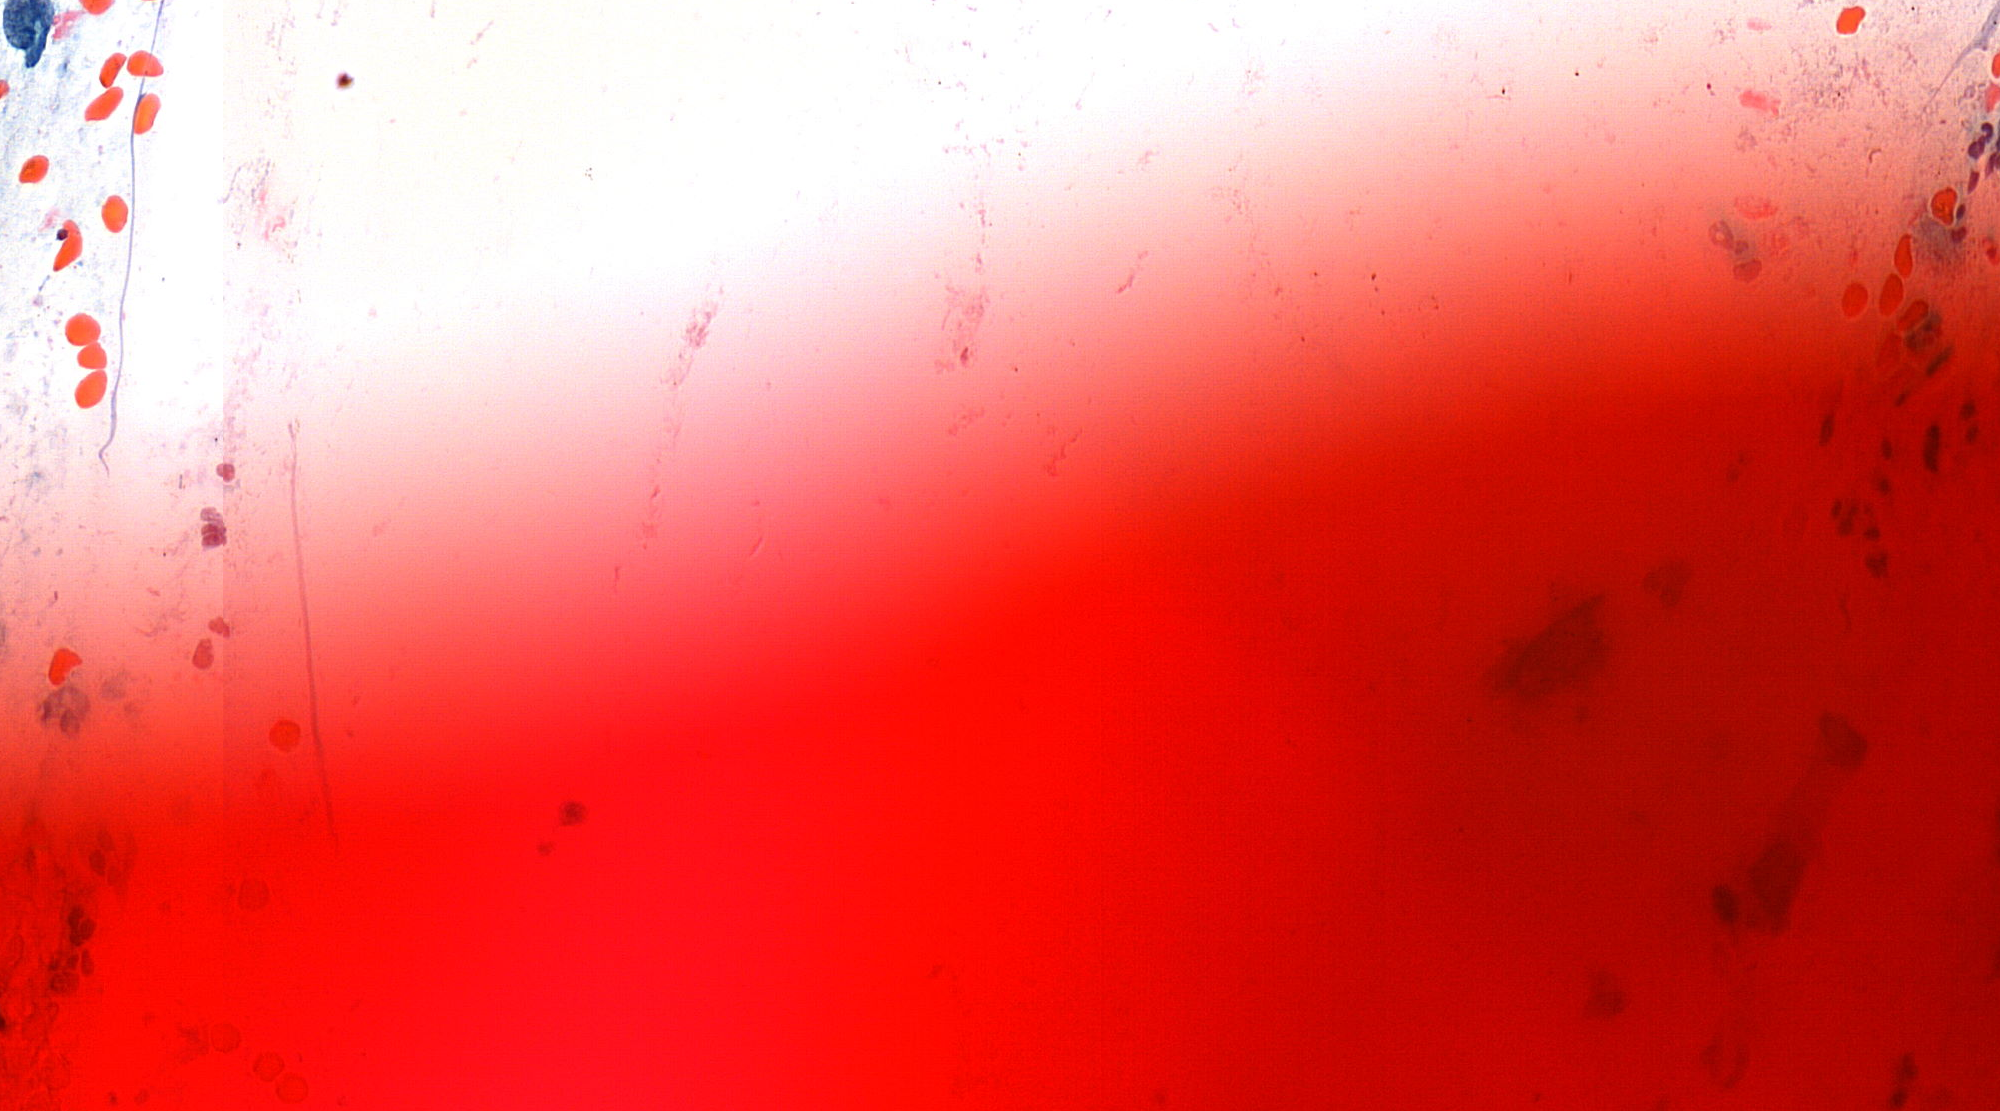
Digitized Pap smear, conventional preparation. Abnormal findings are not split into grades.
Unsuitable for assessment.